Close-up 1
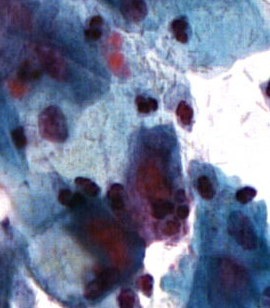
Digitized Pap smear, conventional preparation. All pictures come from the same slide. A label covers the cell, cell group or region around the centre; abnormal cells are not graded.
No epithelial abnormality (NILM).
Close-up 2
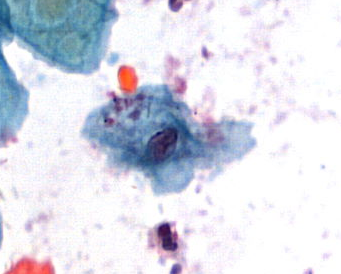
Seen here: no epithelial abnormality (NILM).
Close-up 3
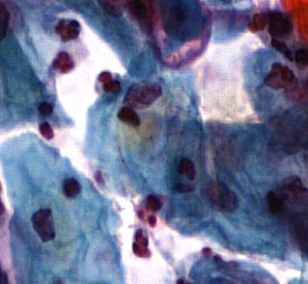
Interpretation: no epithelial abnormality (NILM).
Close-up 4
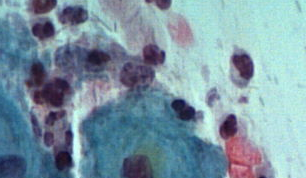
Classified as not suitable for evaluation.
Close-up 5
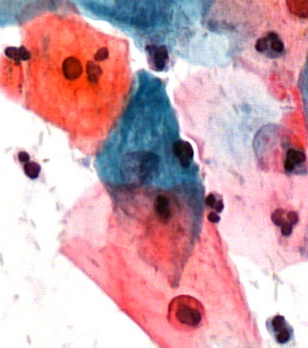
Seen here: no epithelial abnormality (NILM).
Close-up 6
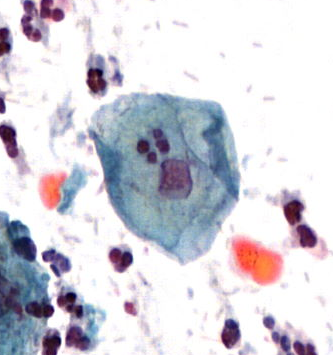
Read as no epithelial abnormality (NILM).